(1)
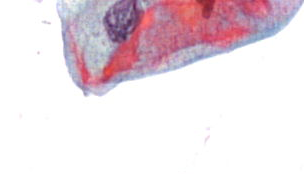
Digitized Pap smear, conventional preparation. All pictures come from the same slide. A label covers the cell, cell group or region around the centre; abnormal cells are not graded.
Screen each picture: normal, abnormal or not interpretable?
Interpretation: epithelial cell abnormality.
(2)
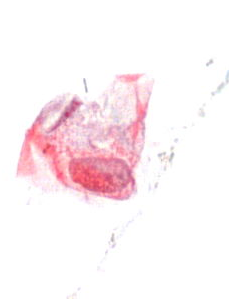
Classified as epithelial cell abnormality.
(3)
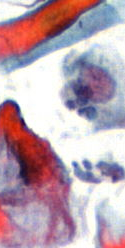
Classified as not interpretable.
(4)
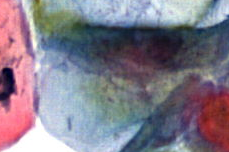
Classified as not interpretable.
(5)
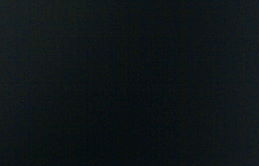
Interpretation: not interpretable.